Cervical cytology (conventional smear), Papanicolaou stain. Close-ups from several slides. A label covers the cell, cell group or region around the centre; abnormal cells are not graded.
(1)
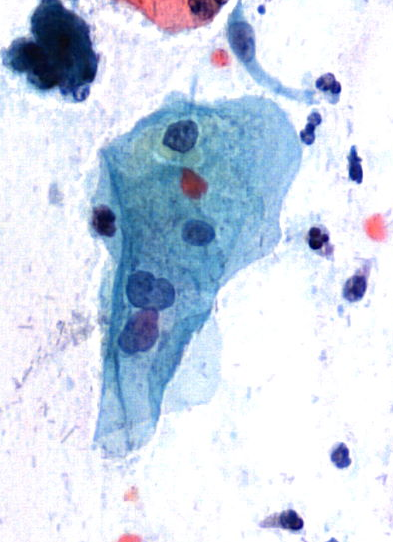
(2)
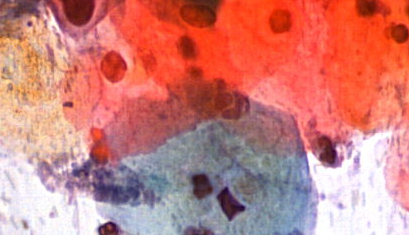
Image 1: abnormal cells (epithelial cell abnormality)
Image 2: negative for intraepithelial lesion or malignancy (NILM)